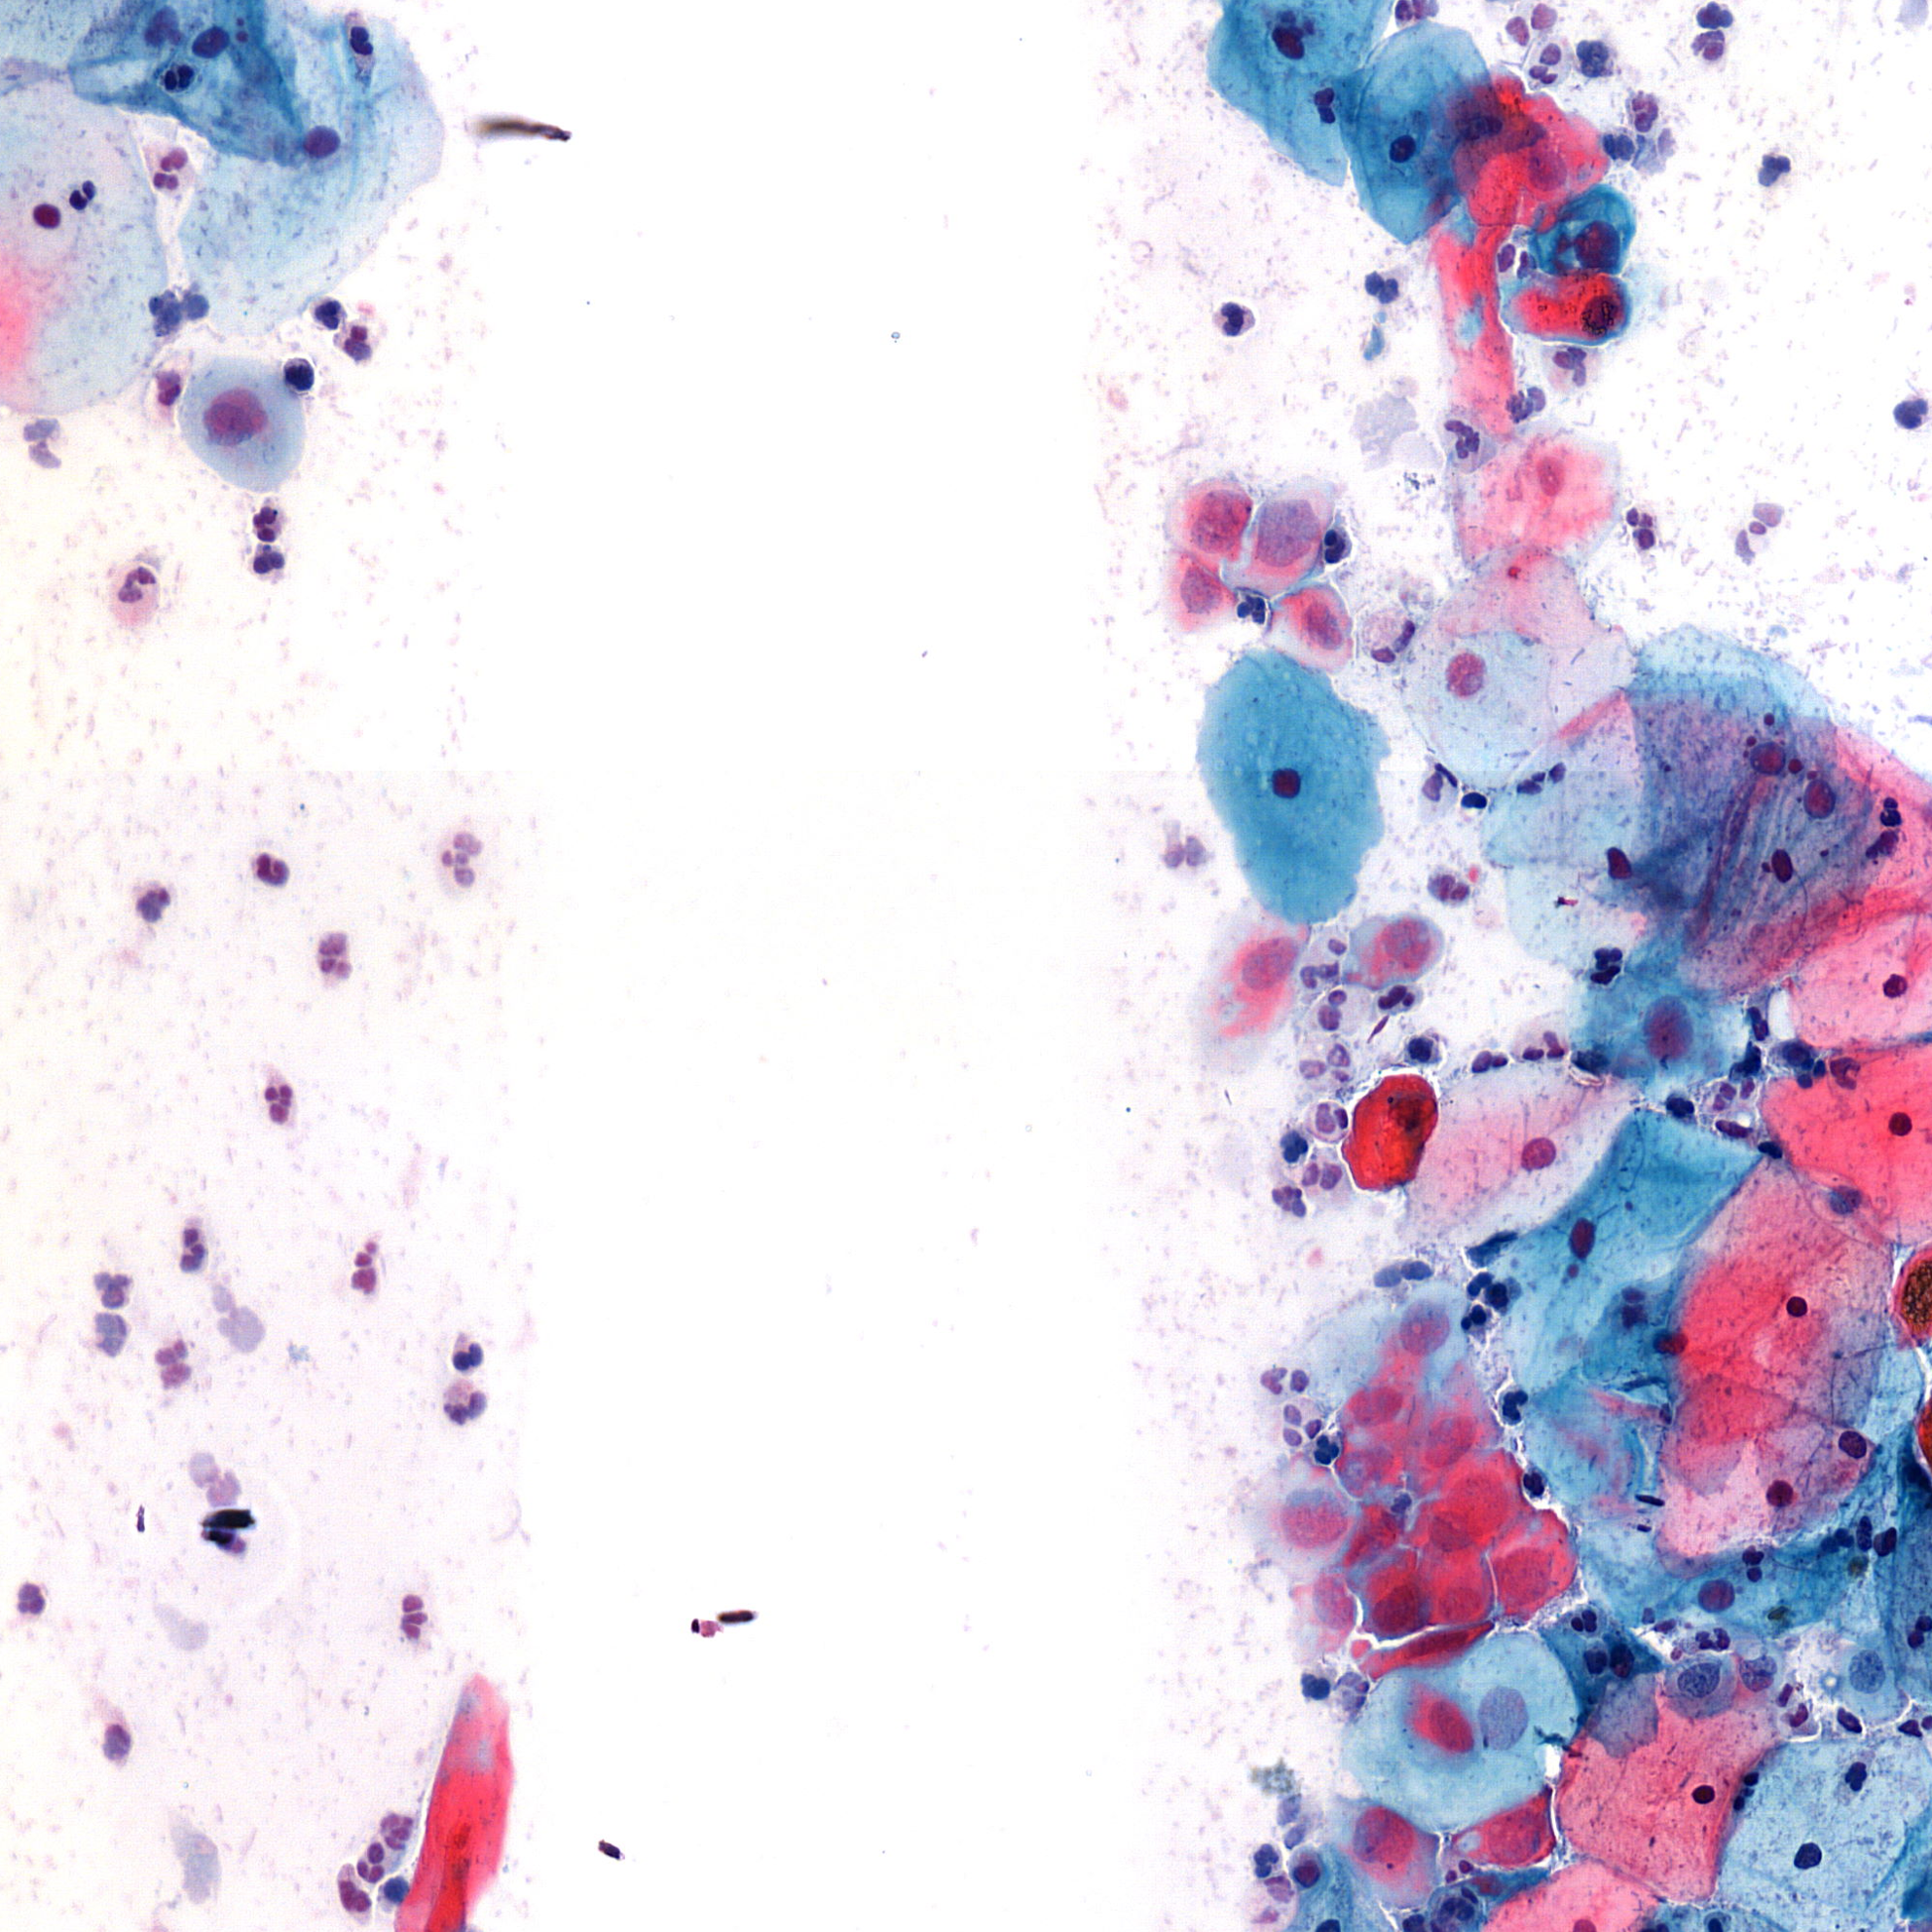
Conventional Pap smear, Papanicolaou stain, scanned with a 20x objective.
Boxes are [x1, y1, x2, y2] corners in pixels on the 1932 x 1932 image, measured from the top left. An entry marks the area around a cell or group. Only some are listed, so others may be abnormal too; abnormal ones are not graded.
- [82, 280, 380, 575]: epithelial cell abnormality